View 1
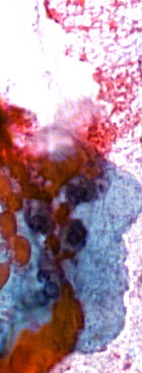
Cervical cytology (conventional smear), Papanicolaou stain.
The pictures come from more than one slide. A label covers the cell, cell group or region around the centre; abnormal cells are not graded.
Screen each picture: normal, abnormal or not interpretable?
Seen here: normal, NILM.
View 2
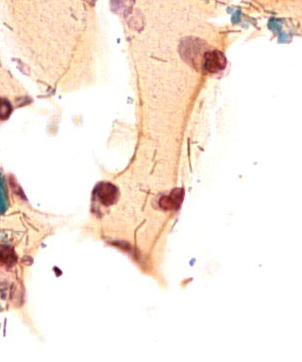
Classified as unsuitable for assessment.
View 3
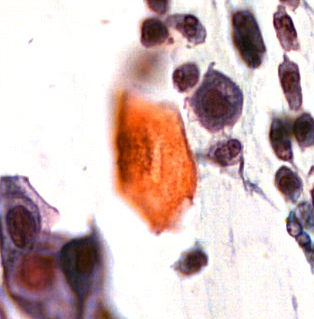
Abnormal epithelial cells.
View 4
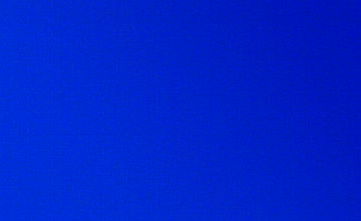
Seen here: unsuitable for assessment.
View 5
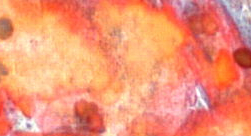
Interpretation: unsuitable for assessment.
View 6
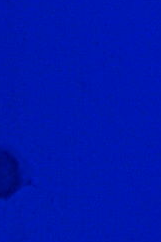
Seen here: unsuitable for assessment.